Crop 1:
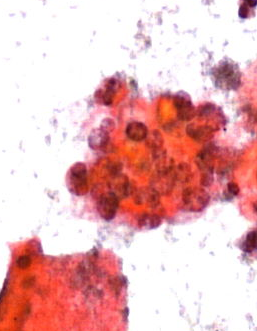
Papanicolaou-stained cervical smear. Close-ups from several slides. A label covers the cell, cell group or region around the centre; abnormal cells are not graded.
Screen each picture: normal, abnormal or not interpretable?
Unsuitable for assessment.
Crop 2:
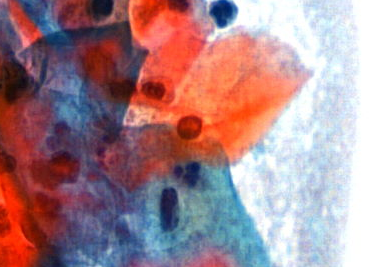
Seen here: negative for intraepithelial lesion or malignancy (NILM).
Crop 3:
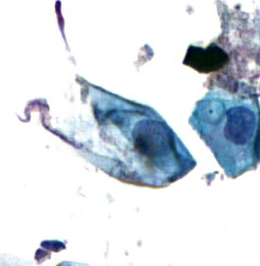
Classified as epithelial cell abnormality.
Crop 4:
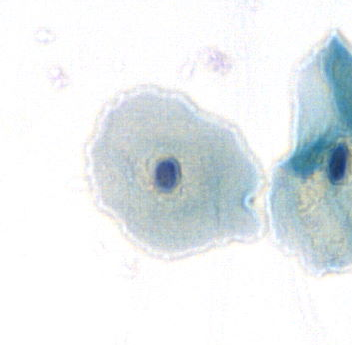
Interpretation: negative for intraepithelial lesion or malignancy (NILM).
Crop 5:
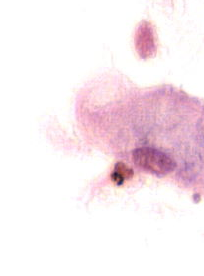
Seen here: negative for intraepithelial lesion or malignancy (NILM).